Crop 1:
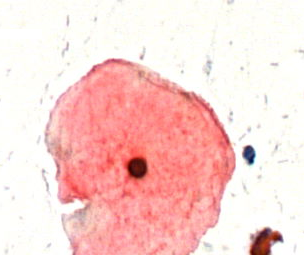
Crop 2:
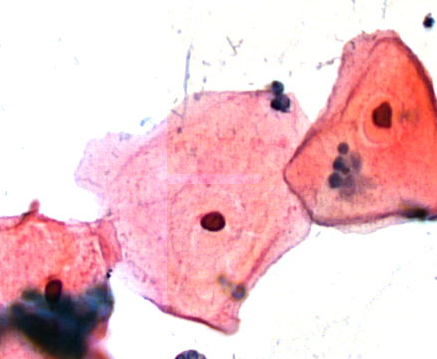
Cervical cytology (conventional smear), Papanicolaou stain.
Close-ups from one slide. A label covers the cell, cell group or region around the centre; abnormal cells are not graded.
Crop 1: normal, NILM
Crop 2: normal, NILM